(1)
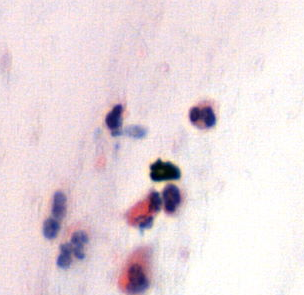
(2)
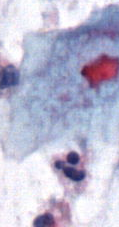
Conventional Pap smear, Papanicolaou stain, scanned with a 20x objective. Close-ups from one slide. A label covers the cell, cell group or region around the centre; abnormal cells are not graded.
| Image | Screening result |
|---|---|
| 1 | not interpretable |
| 2 | not interpretable |